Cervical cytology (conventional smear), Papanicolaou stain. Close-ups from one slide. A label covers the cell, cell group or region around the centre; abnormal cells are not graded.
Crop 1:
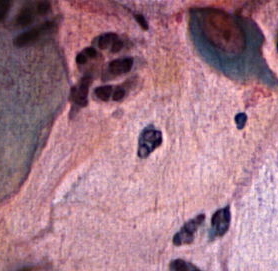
Seen here: not suitable for evaluation.
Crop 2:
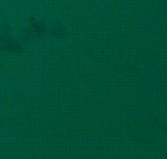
Classified as not suitable for evaluation.
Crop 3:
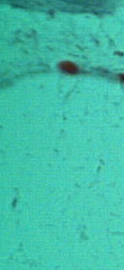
Read as not suitable for evaluation.
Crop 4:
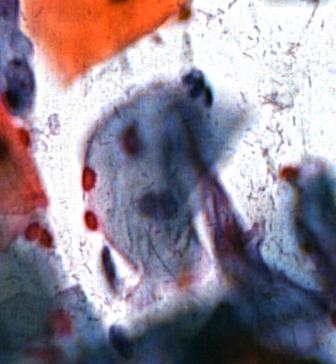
Interpretation: not suitable for evaluation.